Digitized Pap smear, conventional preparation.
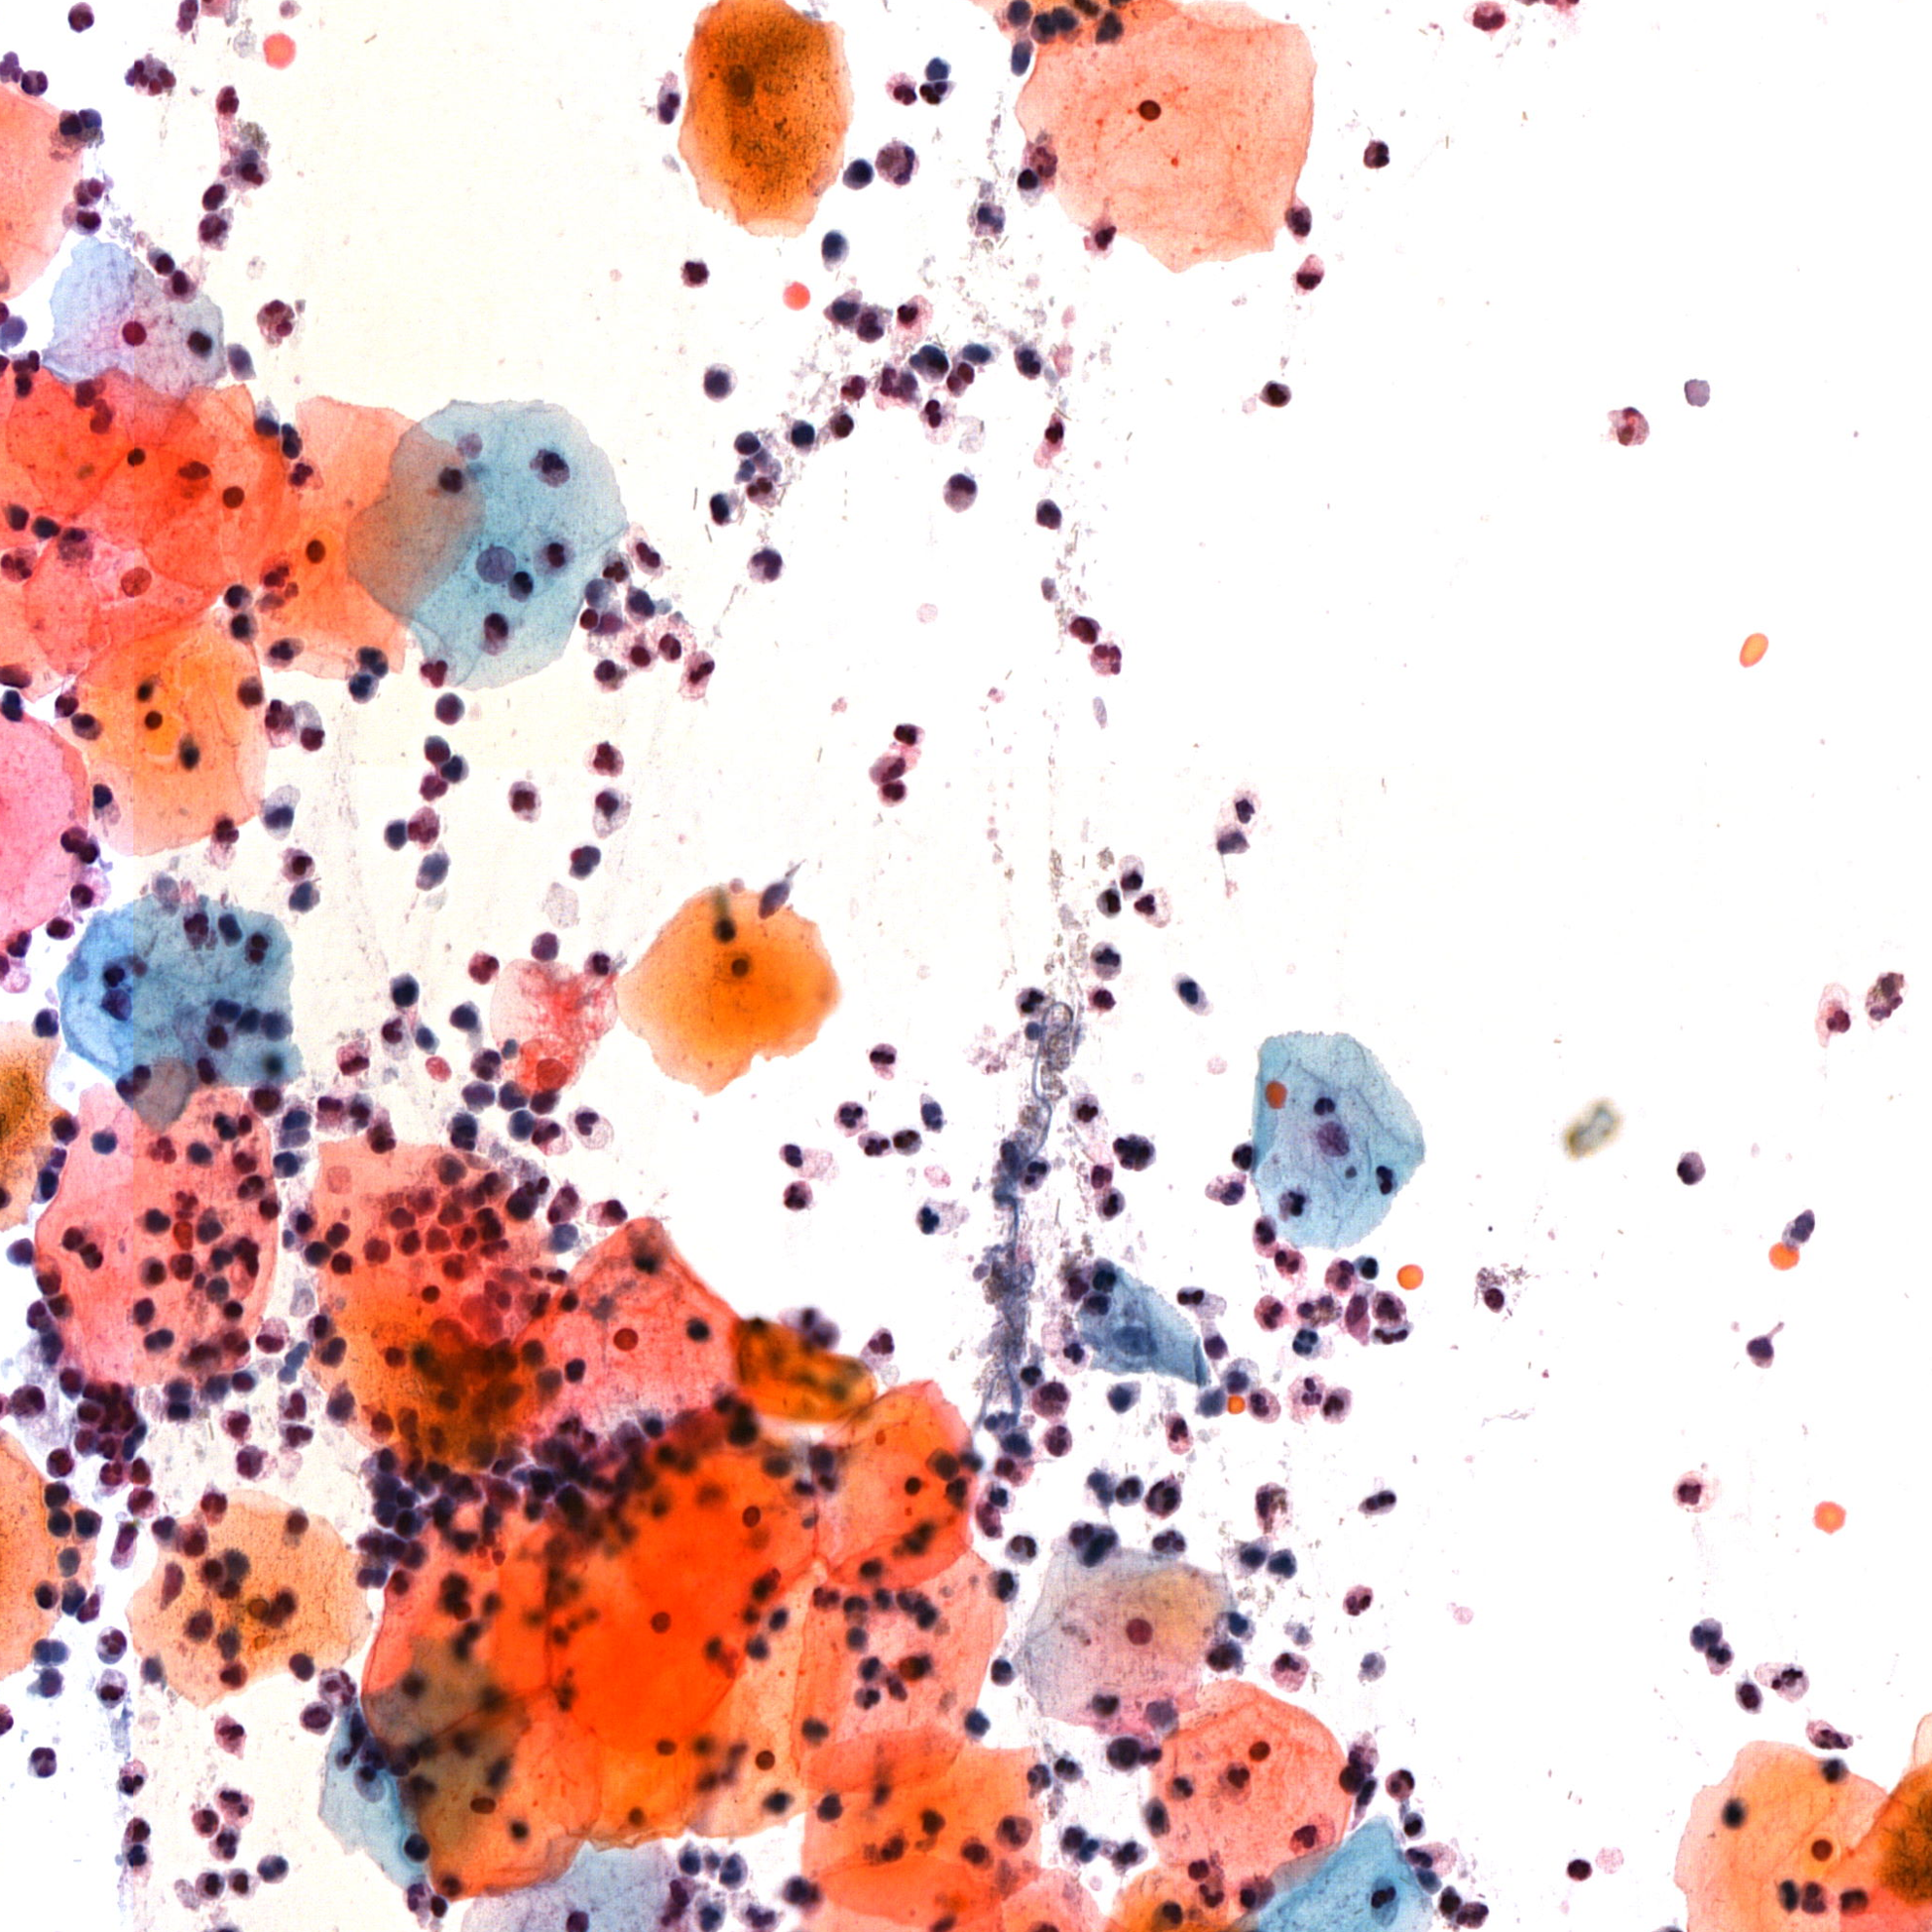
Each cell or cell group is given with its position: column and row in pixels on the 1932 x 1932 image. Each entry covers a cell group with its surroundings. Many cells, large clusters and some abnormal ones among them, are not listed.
1. Normal cells (NILM): column 766, row 157
2. Normal cells (NILM): column 1153, row 182
3. Normal cells (NILM): column 737, row 978
4. Normal cells (NILM): column 193, row 1011
5. Abnormal epithelial cells: column 566, row 1041
6. Normal cells (NILM): column 1335, row 1144
7. Normal cells (NILM): column 1143, row 1327
8. Normal cells (NILM): column 40, row 1545
9. Normal cells (NILM): column 386, row 1765
10. Normal cells (NILM): column 1765, row 1822